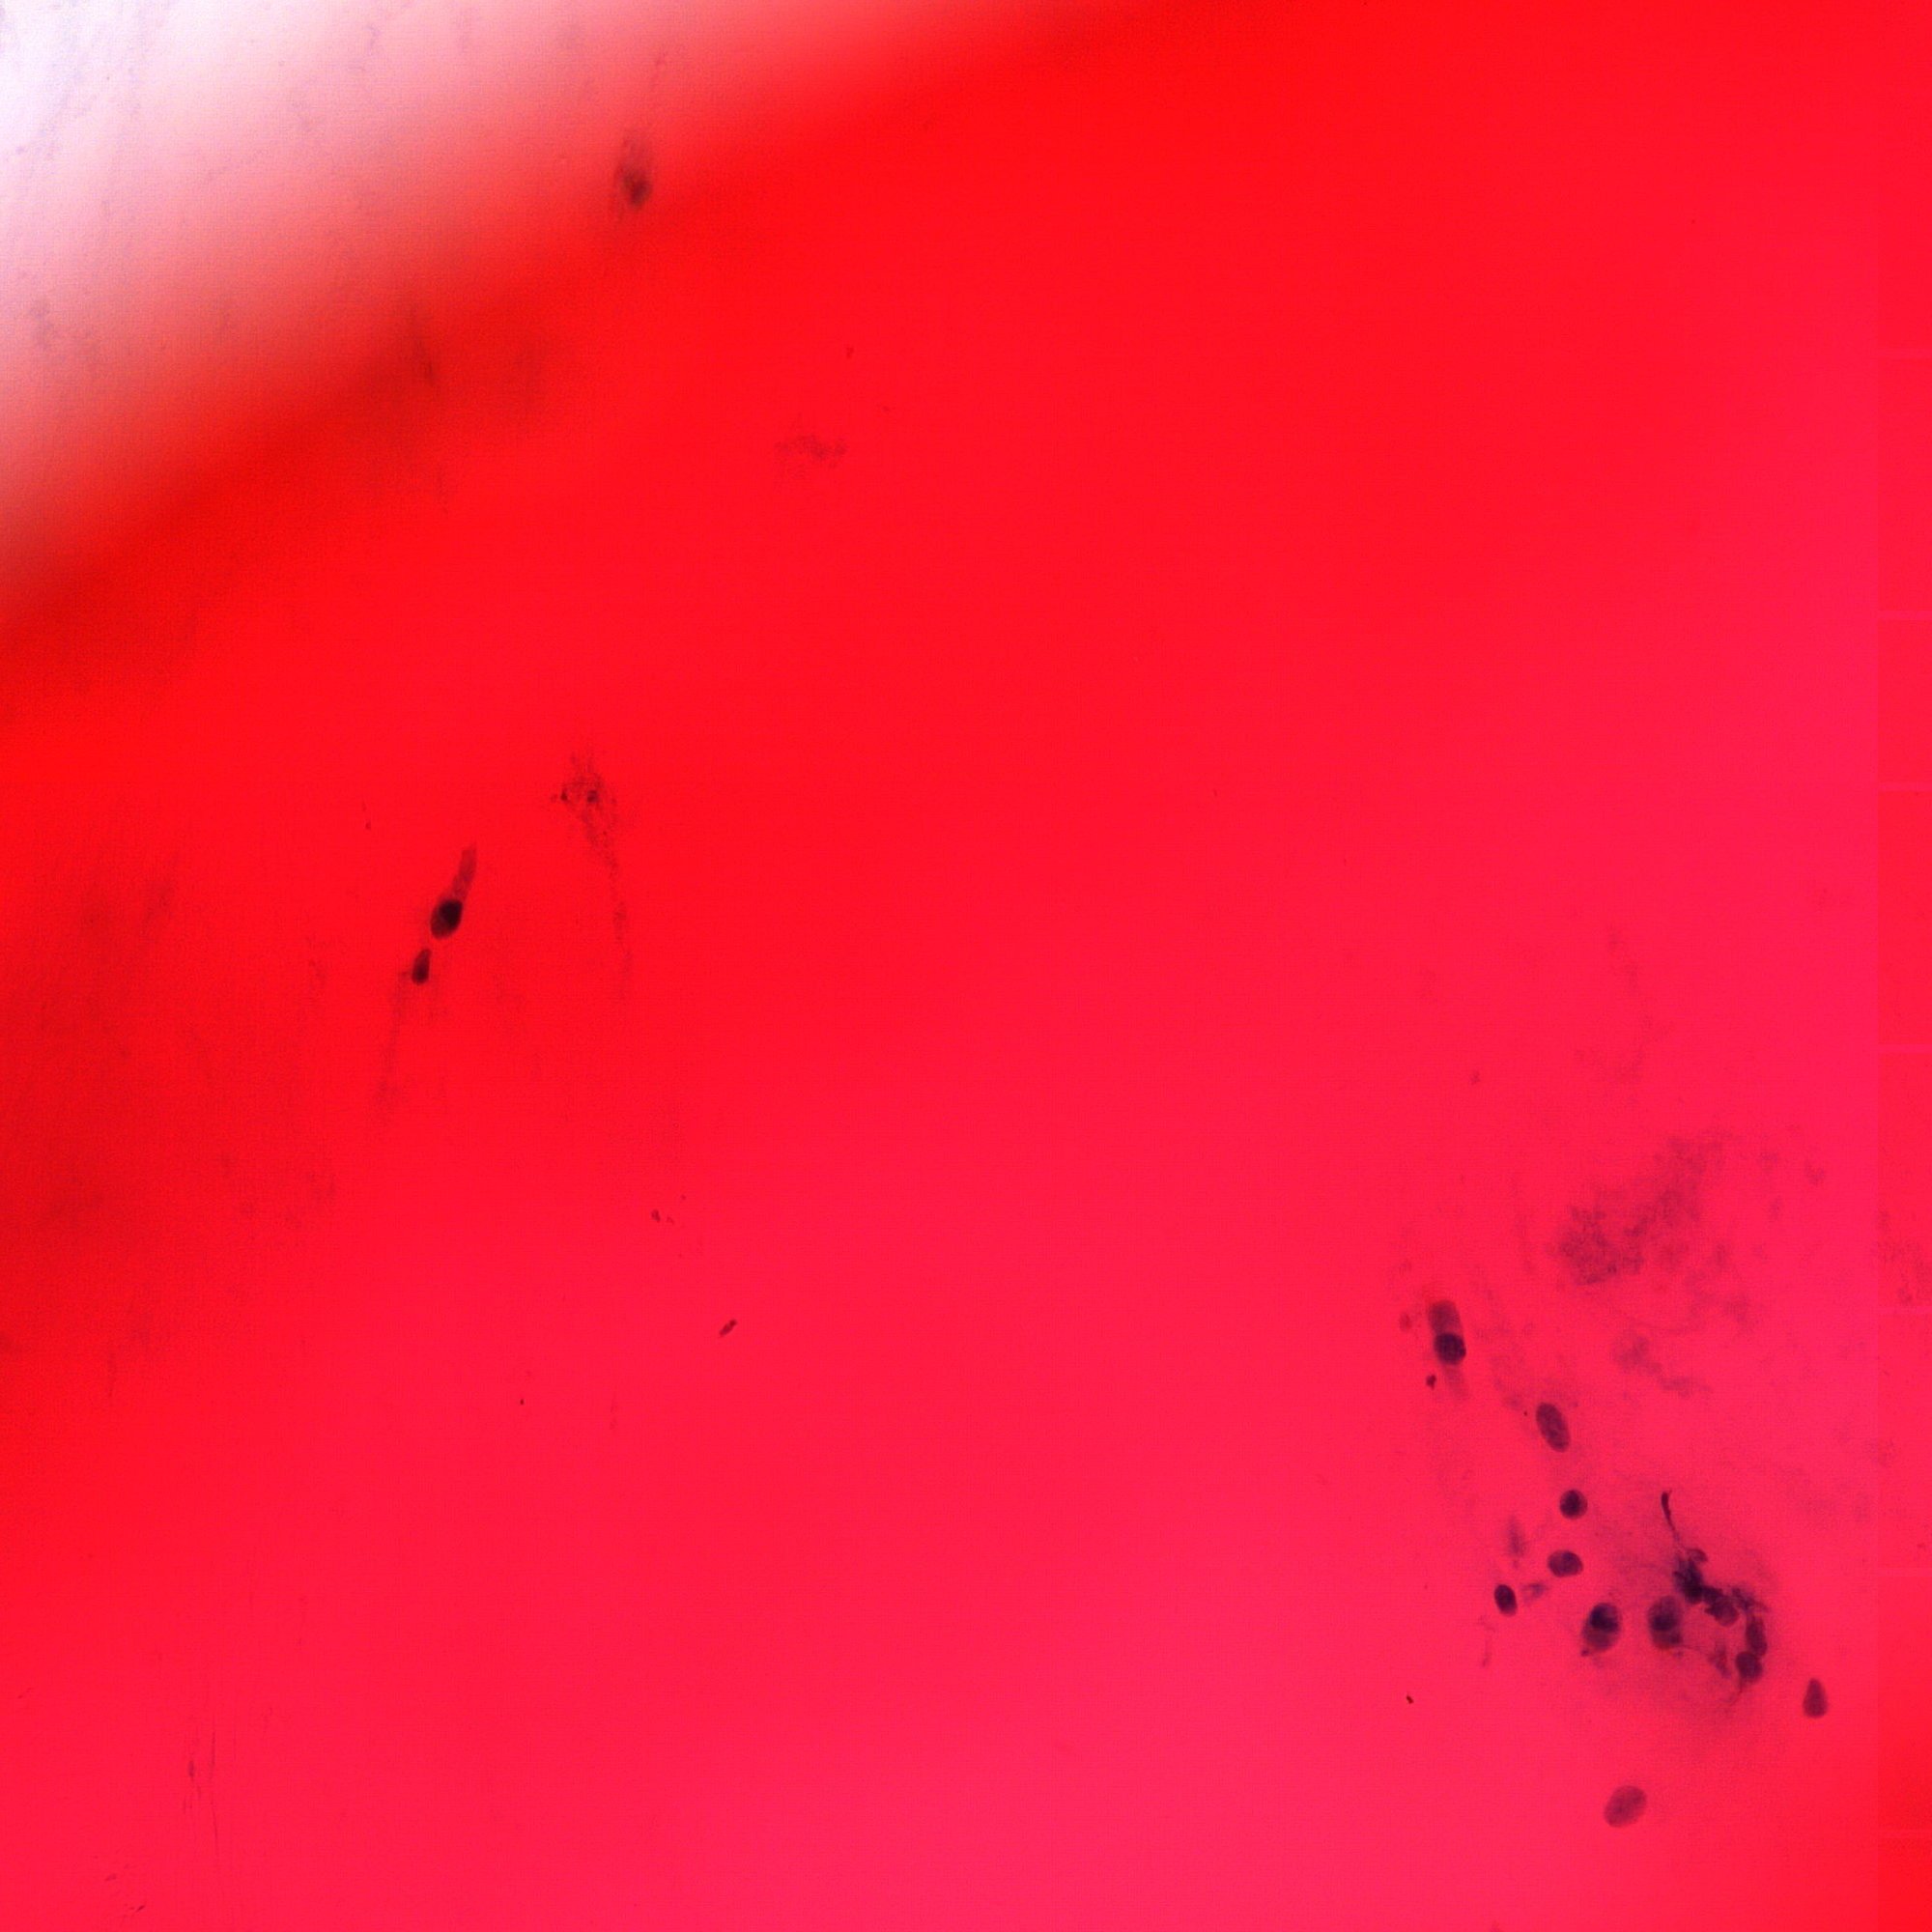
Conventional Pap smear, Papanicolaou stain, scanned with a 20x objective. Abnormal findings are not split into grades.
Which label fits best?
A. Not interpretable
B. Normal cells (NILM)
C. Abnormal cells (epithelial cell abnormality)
A. Not interpretable